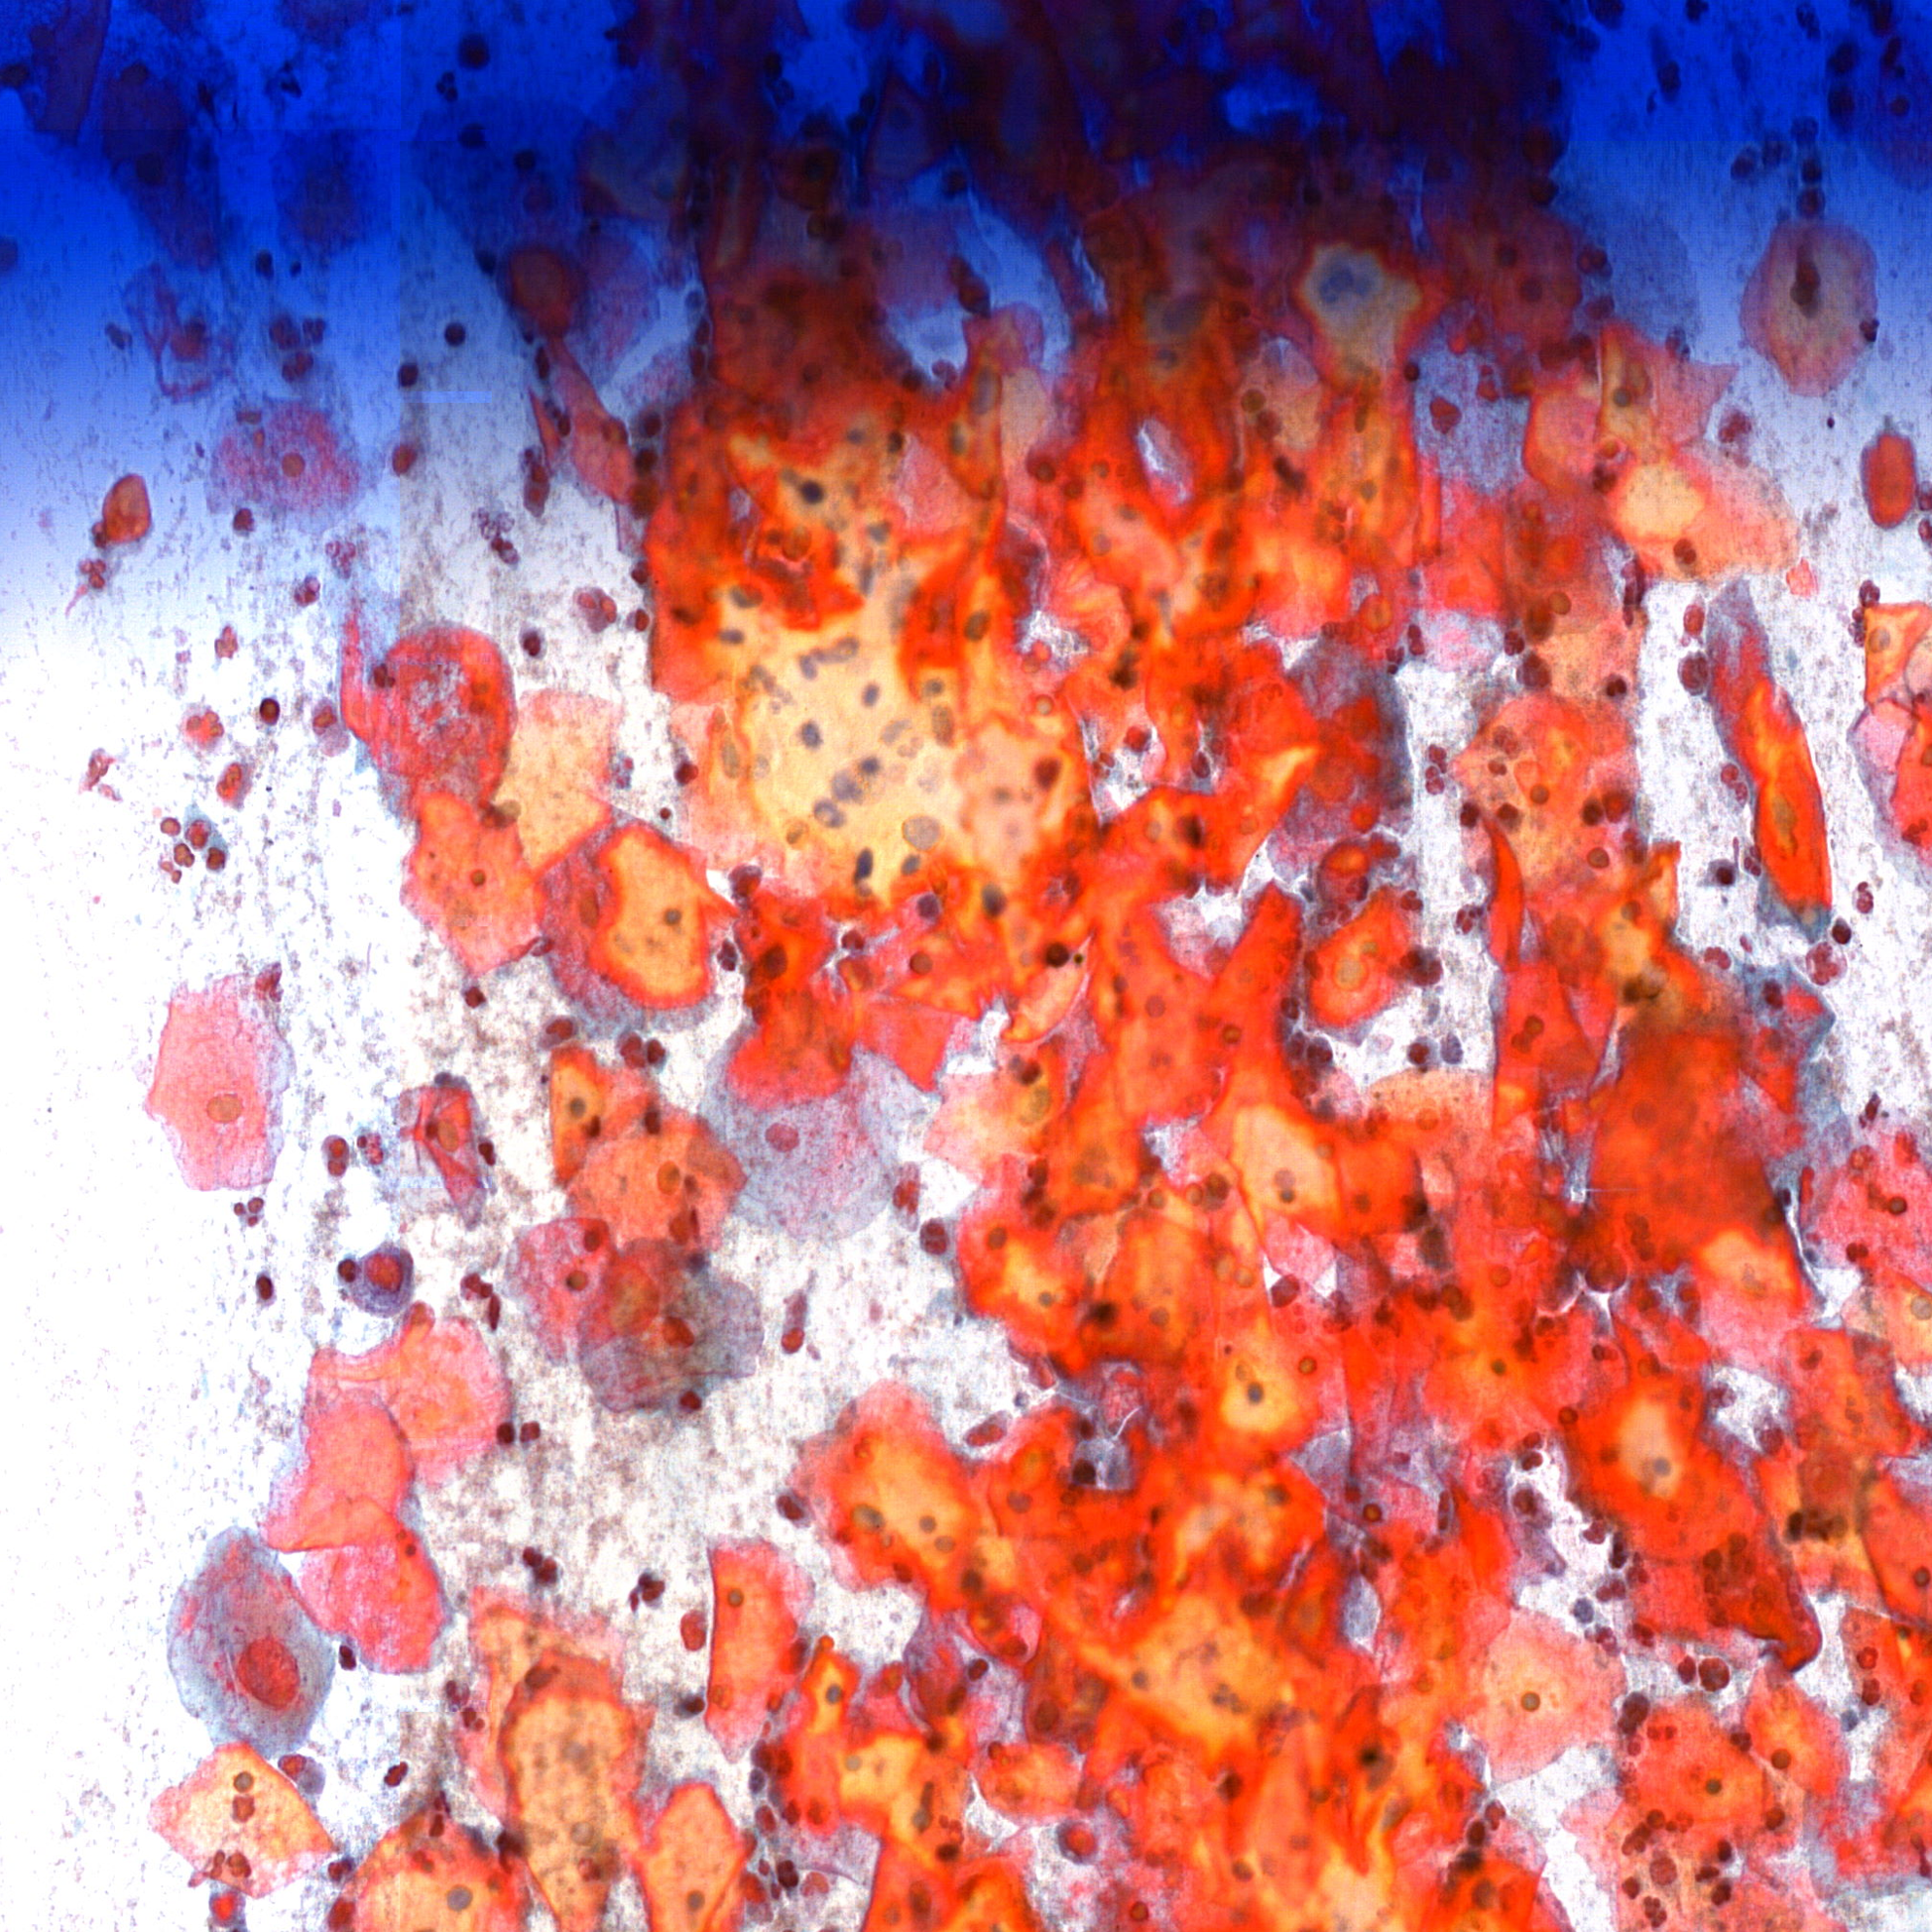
Cervical cytology (conventional smear), Papanicolaou stain.
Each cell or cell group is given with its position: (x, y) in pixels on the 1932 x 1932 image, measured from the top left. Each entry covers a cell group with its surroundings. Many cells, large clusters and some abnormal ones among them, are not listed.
1. Normal cells (NILM): (1766, 777)
2. Normal cells (NILM): (214, 1087)
3. Normal cells (NILM): (643, 1244)
4. Abnormal cells (epithelial cell abnormality): (246, 1629)
5. Normal cells (NILM): (243, 1843)